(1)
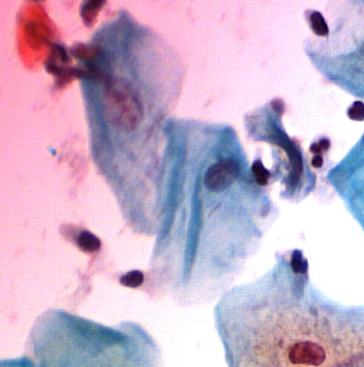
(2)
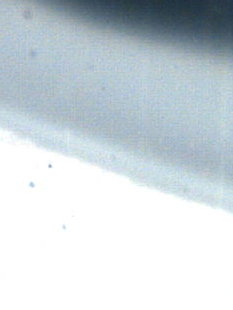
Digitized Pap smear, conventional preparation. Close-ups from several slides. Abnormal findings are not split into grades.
Image 1: normal cells (NILM)
Image 2: not suitable for evaluation